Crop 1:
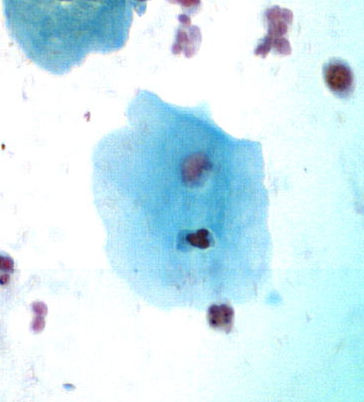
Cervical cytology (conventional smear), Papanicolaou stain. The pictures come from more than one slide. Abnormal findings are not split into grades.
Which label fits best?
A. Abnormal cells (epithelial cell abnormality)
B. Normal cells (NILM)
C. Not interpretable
B. Normal cells (NILM)
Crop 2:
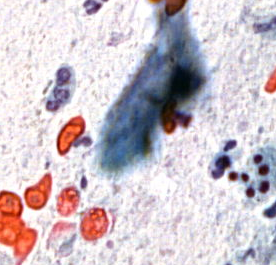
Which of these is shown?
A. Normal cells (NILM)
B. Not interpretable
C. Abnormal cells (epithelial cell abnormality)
B. Not interpretable
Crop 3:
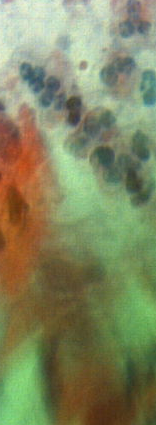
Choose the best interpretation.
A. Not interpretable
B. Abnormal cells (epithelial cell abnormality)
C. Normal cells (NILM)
A. Not interpretable